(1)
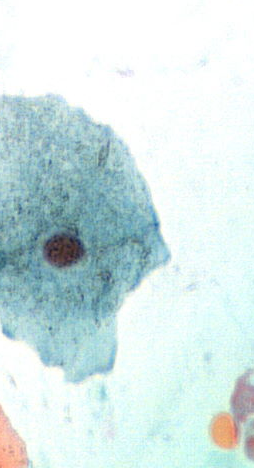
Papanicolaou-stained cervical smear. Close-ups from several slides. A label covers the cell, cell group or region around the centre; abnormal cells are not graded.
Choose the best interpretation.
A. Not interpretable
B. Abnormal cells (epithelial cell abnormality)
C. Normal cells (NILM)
C. Normal cells (NILM)
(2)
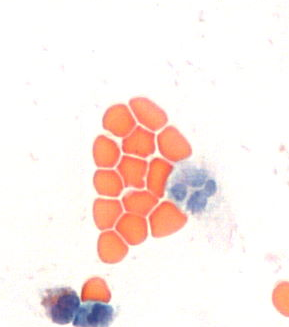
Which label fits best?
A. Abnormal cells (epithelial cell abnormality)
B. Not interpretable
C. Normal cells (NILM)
B. Not interpretable
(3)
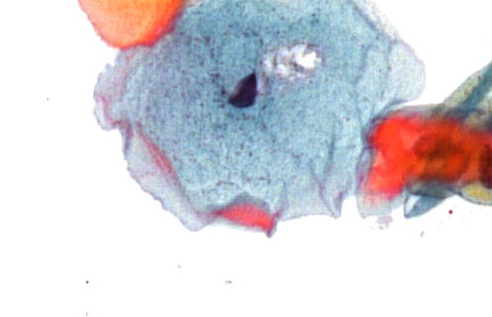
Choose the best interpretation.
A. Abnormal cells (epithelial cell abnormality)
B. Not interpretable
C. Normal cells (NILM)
B. Not interpretable